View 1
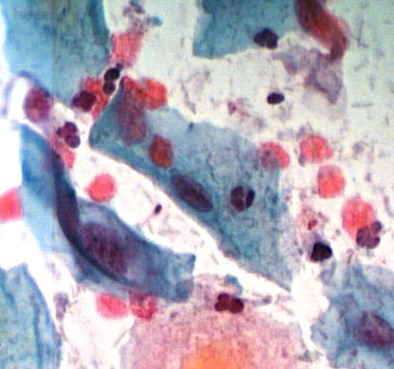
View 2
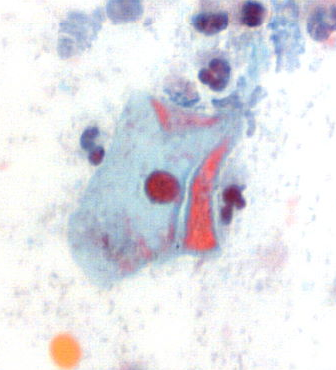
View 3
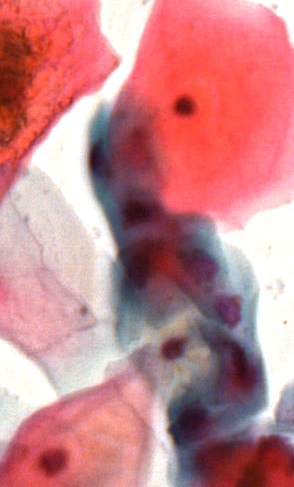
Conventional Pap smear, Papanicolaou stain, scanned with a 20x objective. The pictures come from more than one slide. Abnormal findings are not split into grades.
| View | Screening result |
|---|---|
| 1 | normal cells (NILM) |
| 2 | normal cells (NILM) |
| 3 | not suitable for evaluation |